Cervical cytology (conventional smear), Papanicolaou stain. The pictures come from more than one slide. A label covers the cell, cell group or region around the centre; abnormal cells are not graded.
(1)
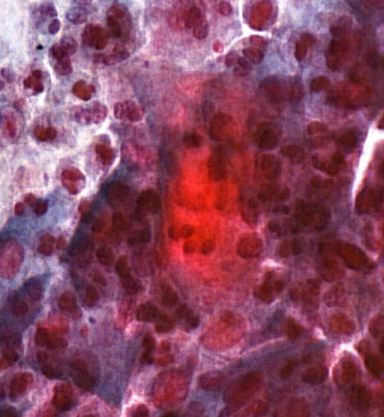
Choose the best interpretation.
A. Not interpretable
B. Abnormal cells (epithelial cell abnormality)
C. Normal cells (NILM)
A. Not interpretable
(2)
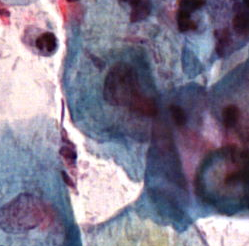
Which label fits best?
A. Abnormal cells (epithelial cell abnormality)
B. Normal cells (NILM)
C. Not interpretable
A. Abnormal cells (epithelial cell abnormality)